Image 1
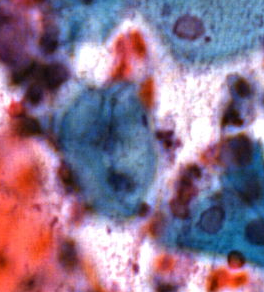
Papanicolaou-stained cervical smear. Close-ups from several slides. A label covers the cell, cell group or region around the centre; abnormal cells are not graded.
Read as not interpretable.
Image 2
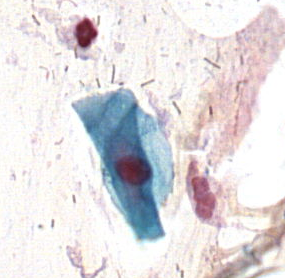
Normal cells (NILM).
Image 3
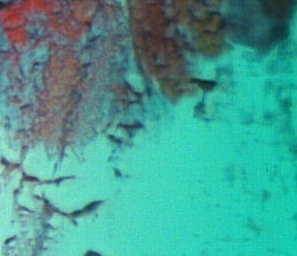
Classified as not interpretable.
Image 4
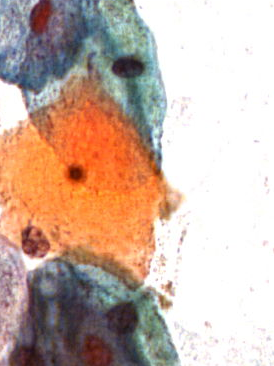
Classified as normal cells (NILM).
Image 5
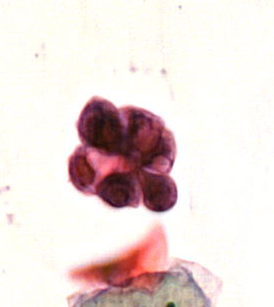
Interpretation: abnormal epithelial cells.